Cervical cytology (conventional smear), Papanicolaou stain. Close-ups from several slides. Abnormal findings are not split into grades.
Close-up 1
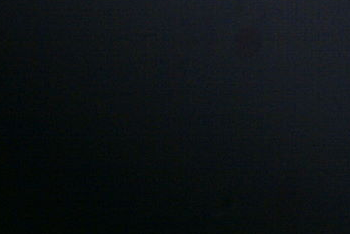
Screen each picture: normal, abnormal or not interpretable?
Read as unsuitable for assessment.
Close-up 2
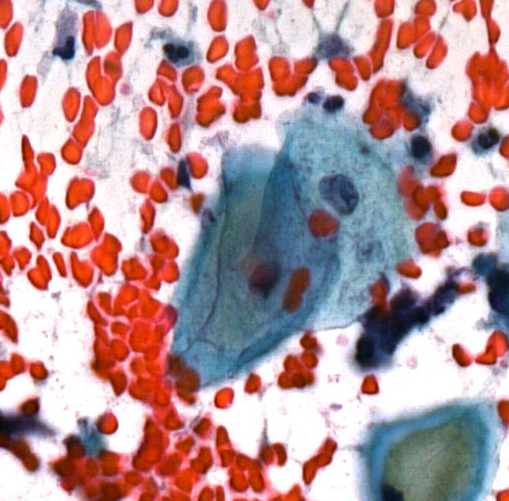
Interpretation: normal cells (NILM).
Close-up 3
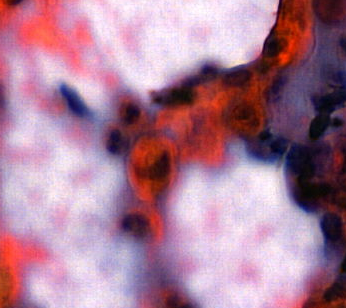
Classified as abnormal epithelial cells.
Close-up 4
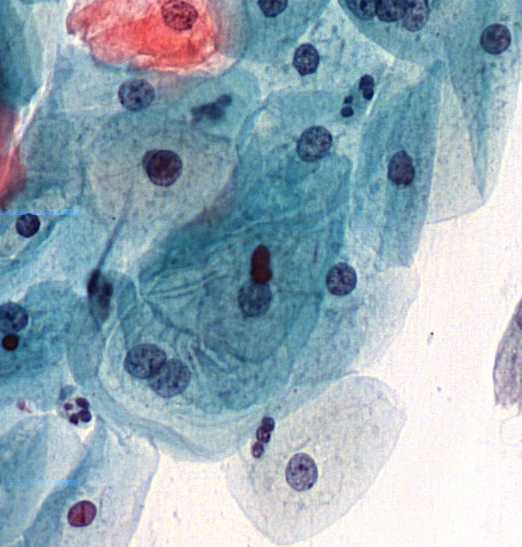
Read as normal cells (NILM).